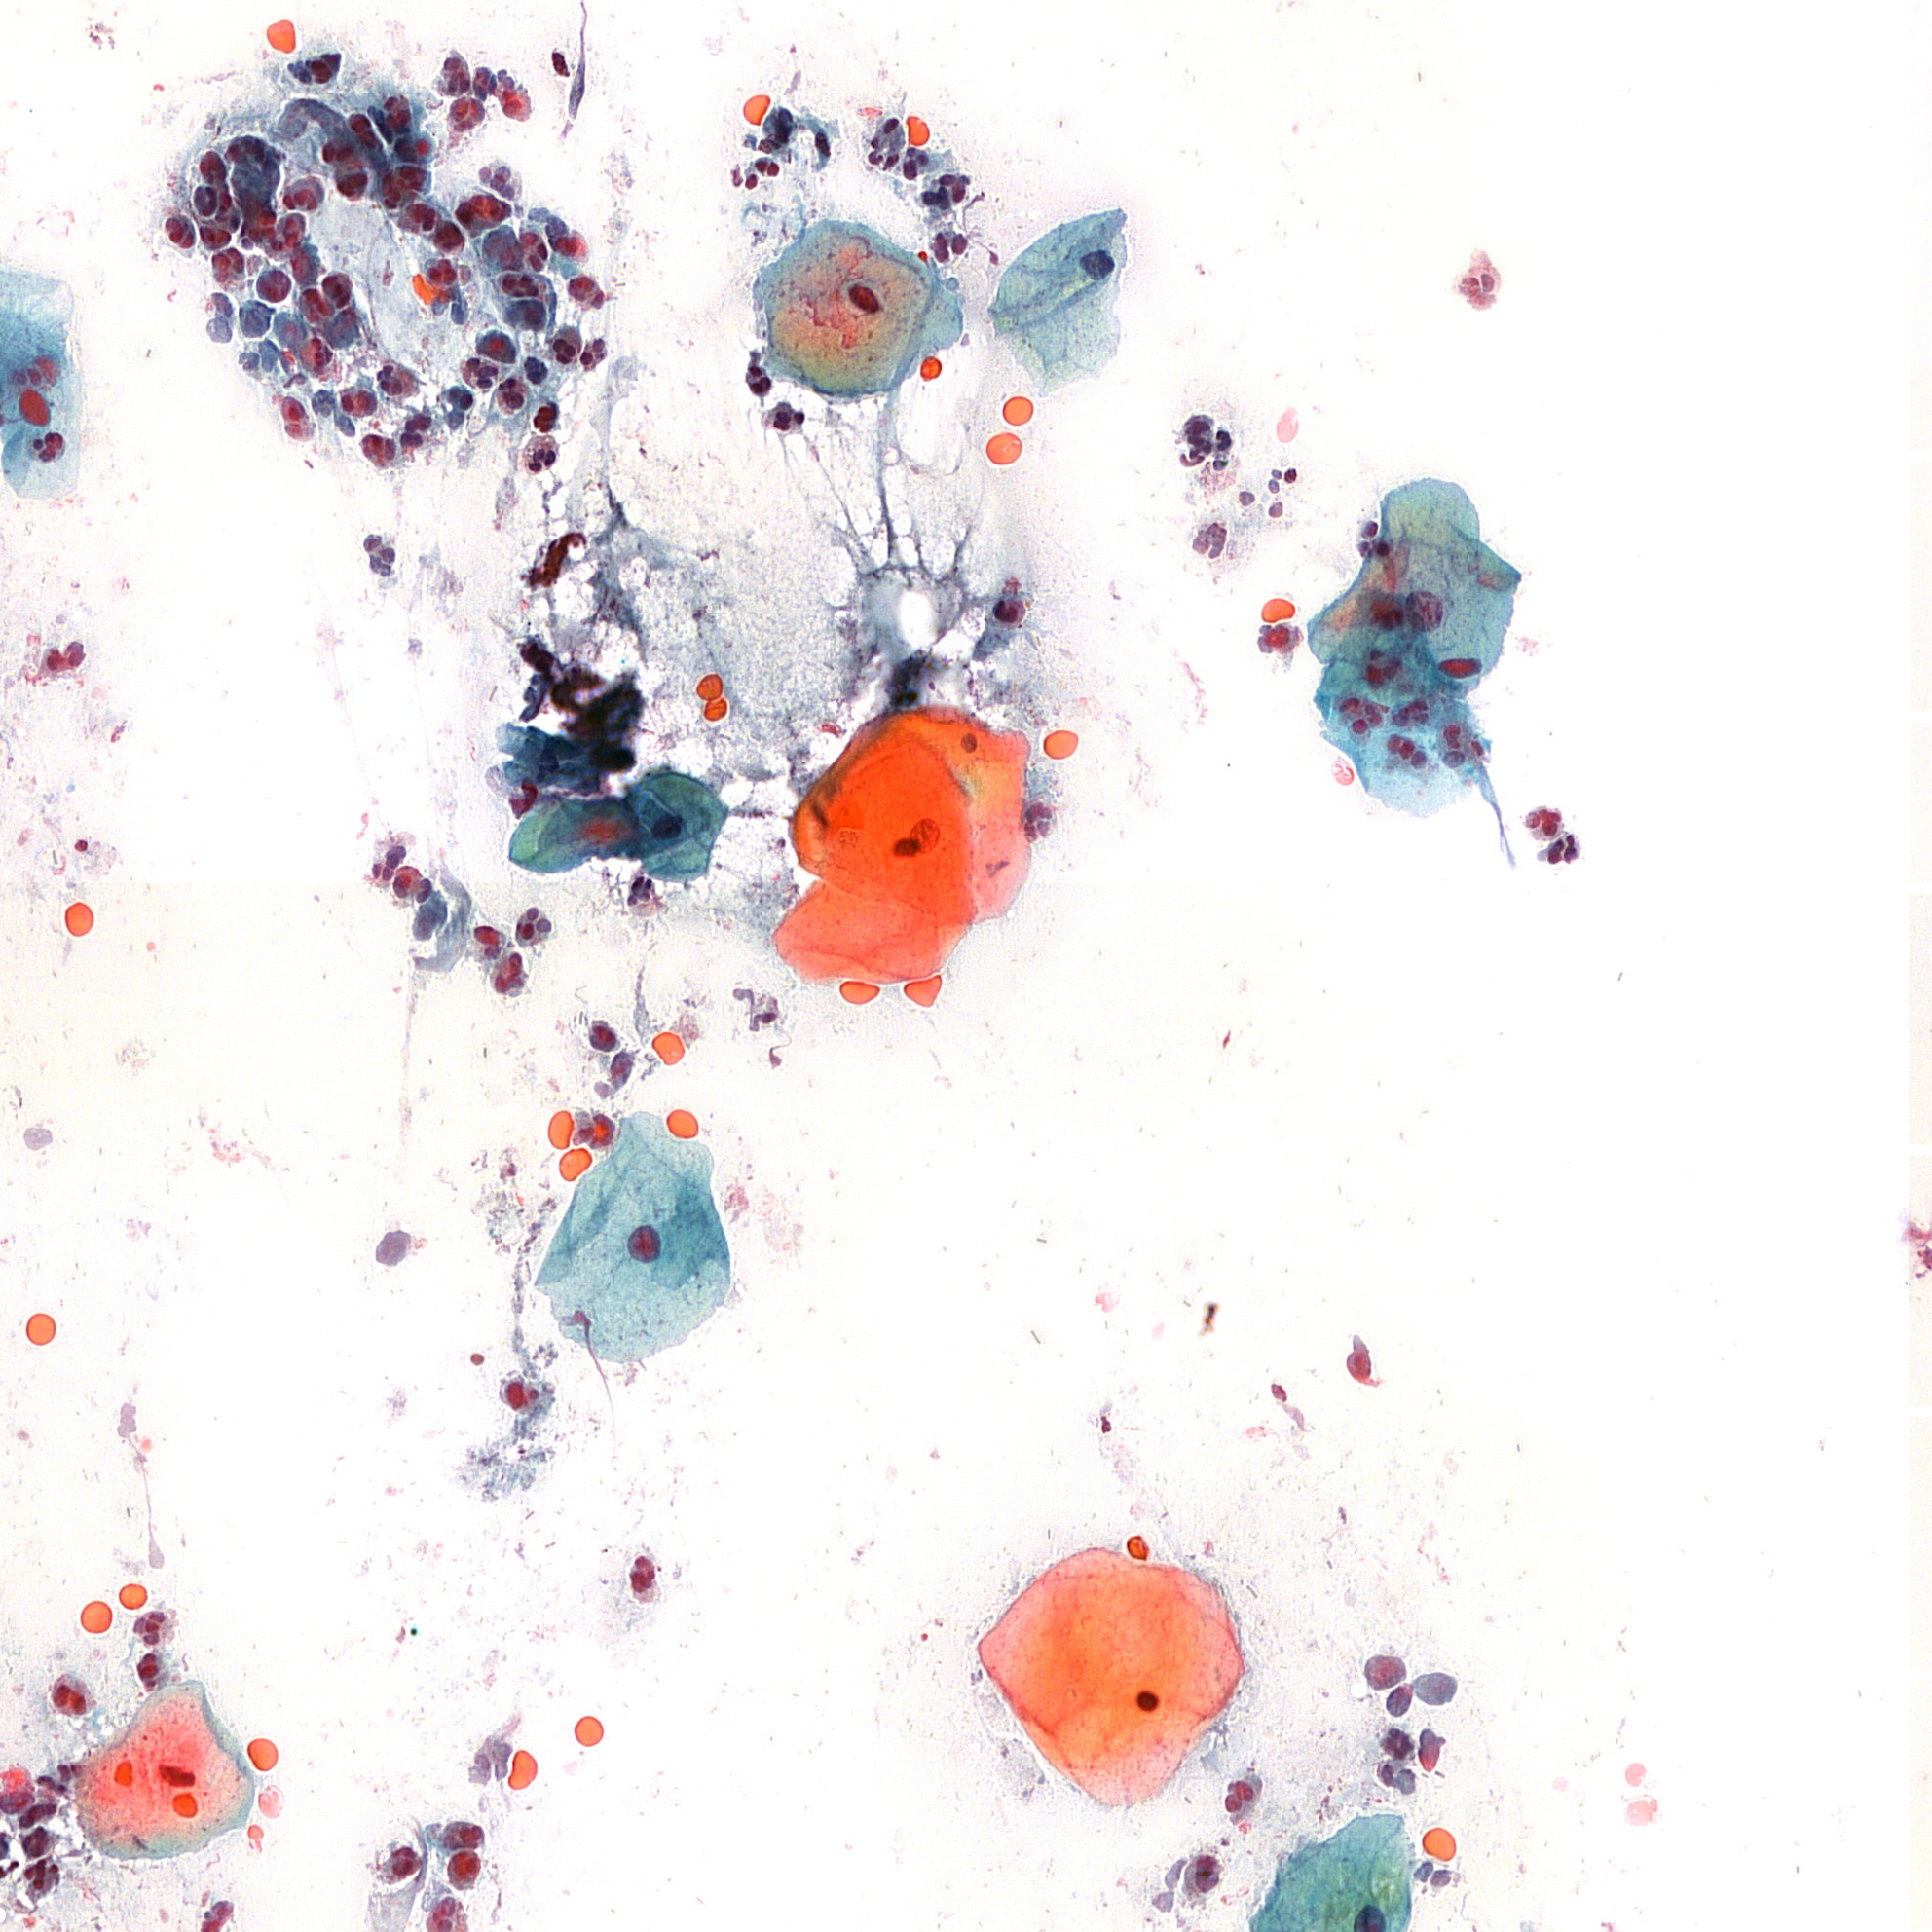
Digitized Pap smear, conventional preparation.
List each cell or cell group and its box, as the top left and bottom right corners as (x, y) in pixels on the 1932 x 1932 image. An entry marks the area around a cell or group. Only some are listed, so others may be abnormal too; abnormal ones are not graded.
Normal cells (NILM) at (699, 622), (1138, 1082)